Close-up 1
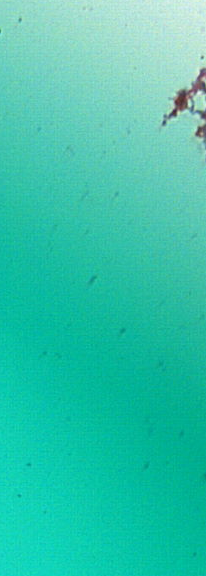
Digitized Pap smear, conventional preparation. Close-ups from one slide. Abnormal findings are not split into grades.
Classified as unsuitable for assessment.
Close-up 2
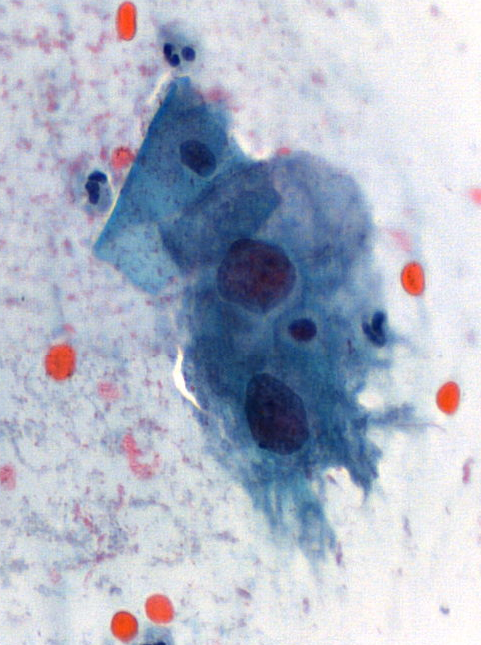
Epithelial cell abnormality.
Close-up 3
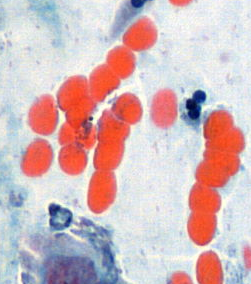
Interpretation: unsuitable for assessment.
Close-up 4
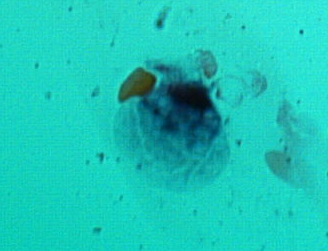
Classified as unsuitable for assessment.
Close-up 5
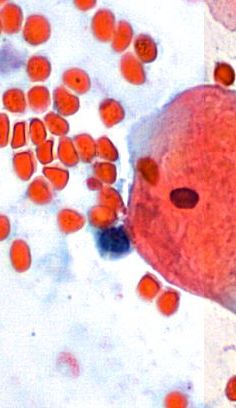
Interpretation: normal cells (NILM).